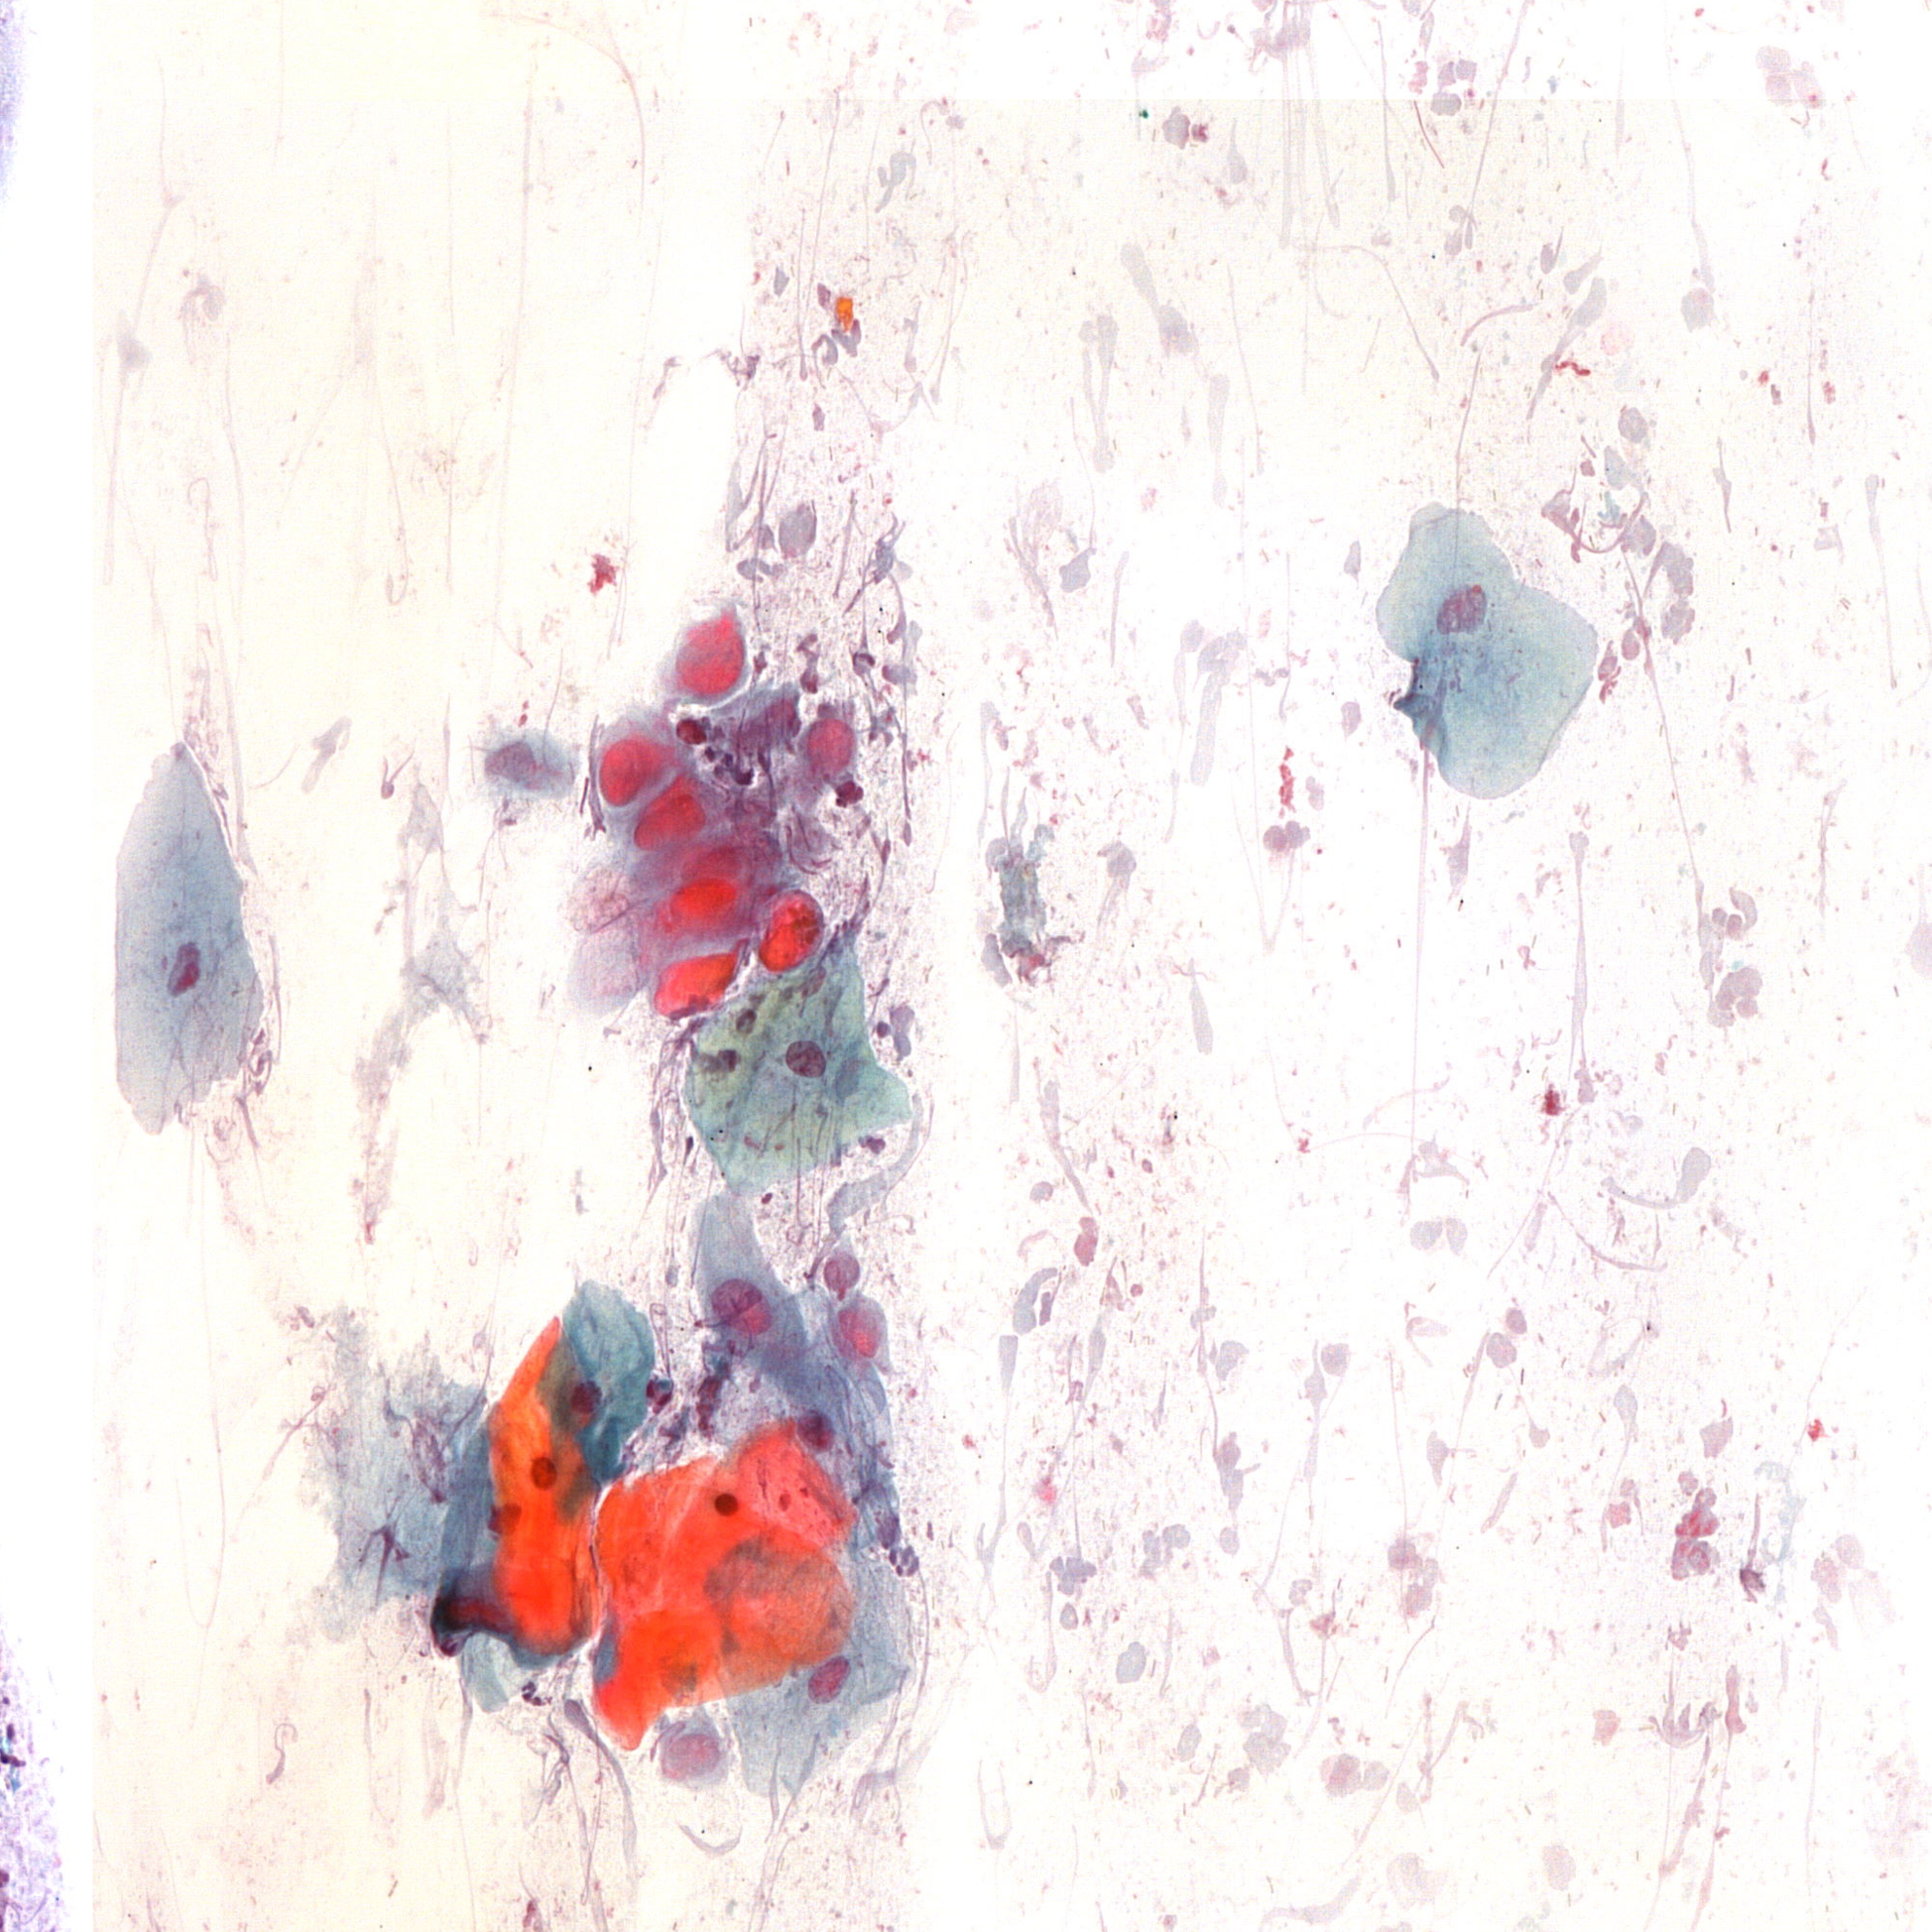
Conventional Pap smear, Papanicolaou stain, scanned with a 20x objective.
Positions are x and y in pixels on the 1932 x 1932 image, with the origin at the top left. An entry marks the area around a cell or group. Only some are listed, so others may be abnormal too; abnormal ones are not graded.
- x=1488, y=650: abnormal cells (epithelial cell abnormality)
- x=189, y=933: abnormal cells (epithelial cell abnormality)
- x=603, y=1392: no epithelial abnormality (NILM)
- x=426, y=1509: no epithelial abnormality (NILM)